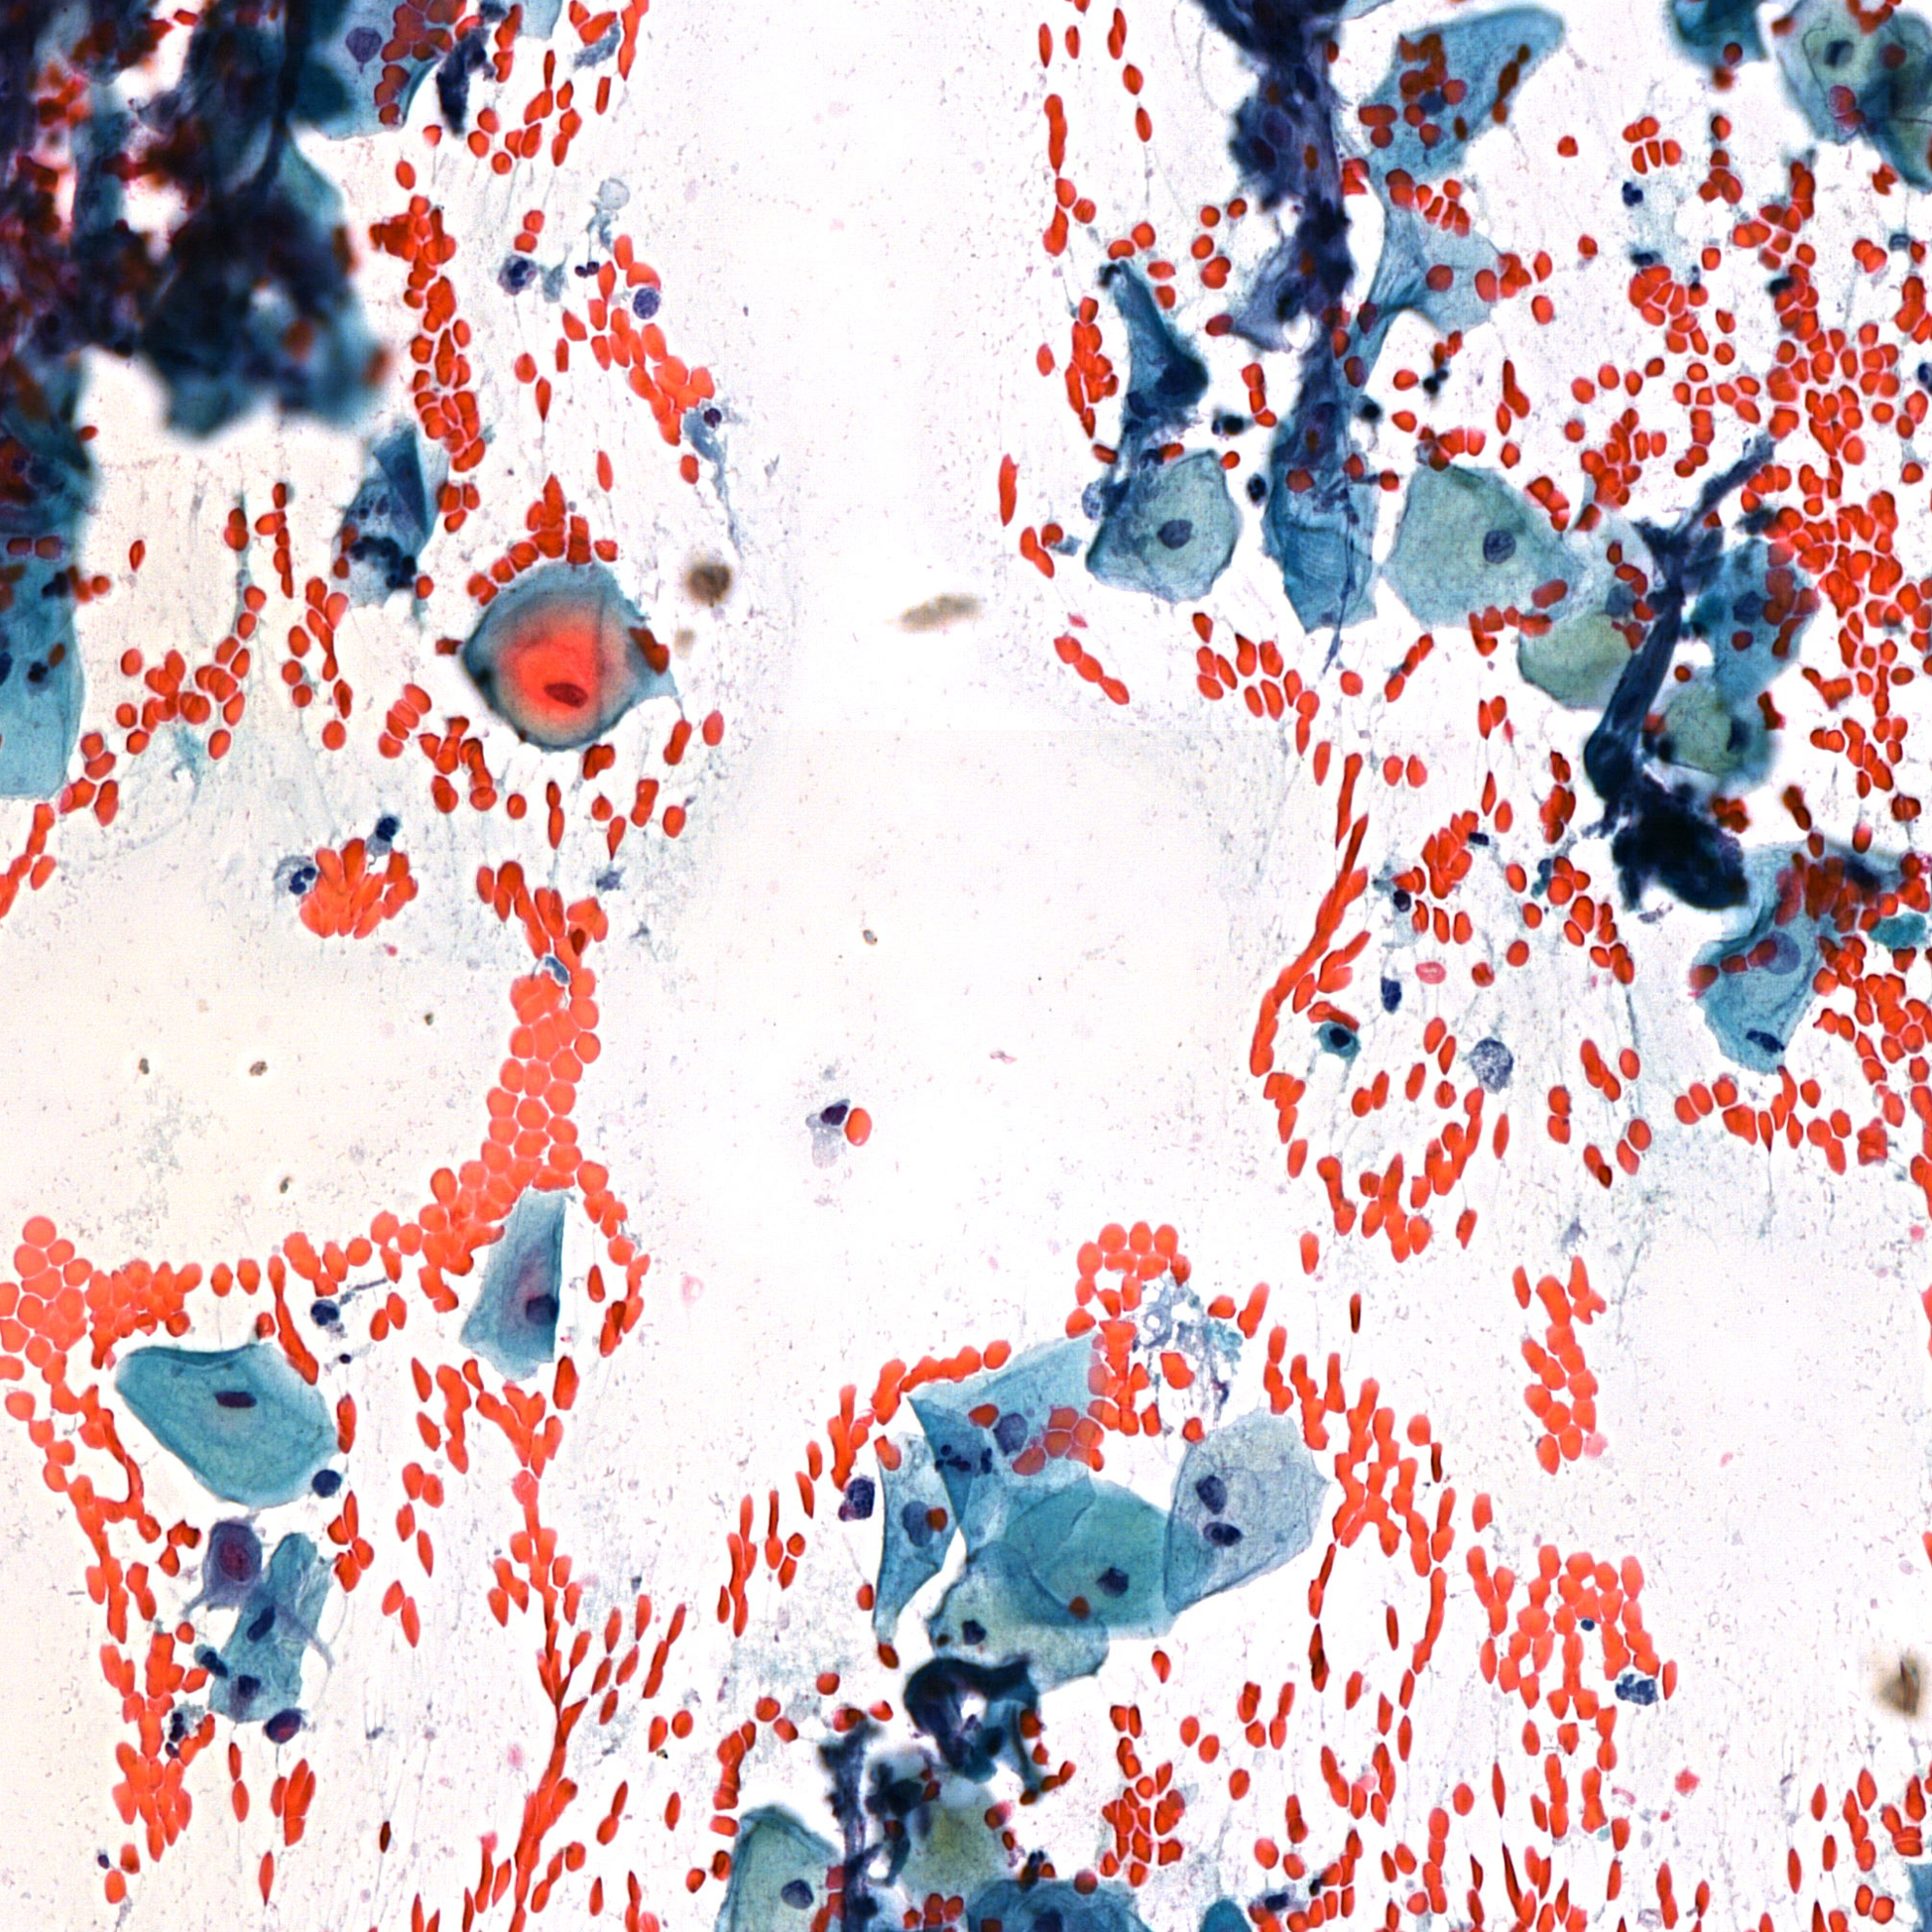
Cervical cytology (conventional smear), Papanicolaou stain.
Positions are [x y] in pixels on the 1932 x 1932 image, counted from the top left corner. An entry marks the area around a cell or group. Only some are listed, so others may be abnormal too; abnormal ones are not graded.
Abnormal epithelial cells: [1282 29]; [1757 1008]
Negative for intraepithelial lesion or malignancy (NILM): [335 19]; [1164 474]; [548 679]; [36 693]; [266 1631]; [934 1834]; [781 1874]